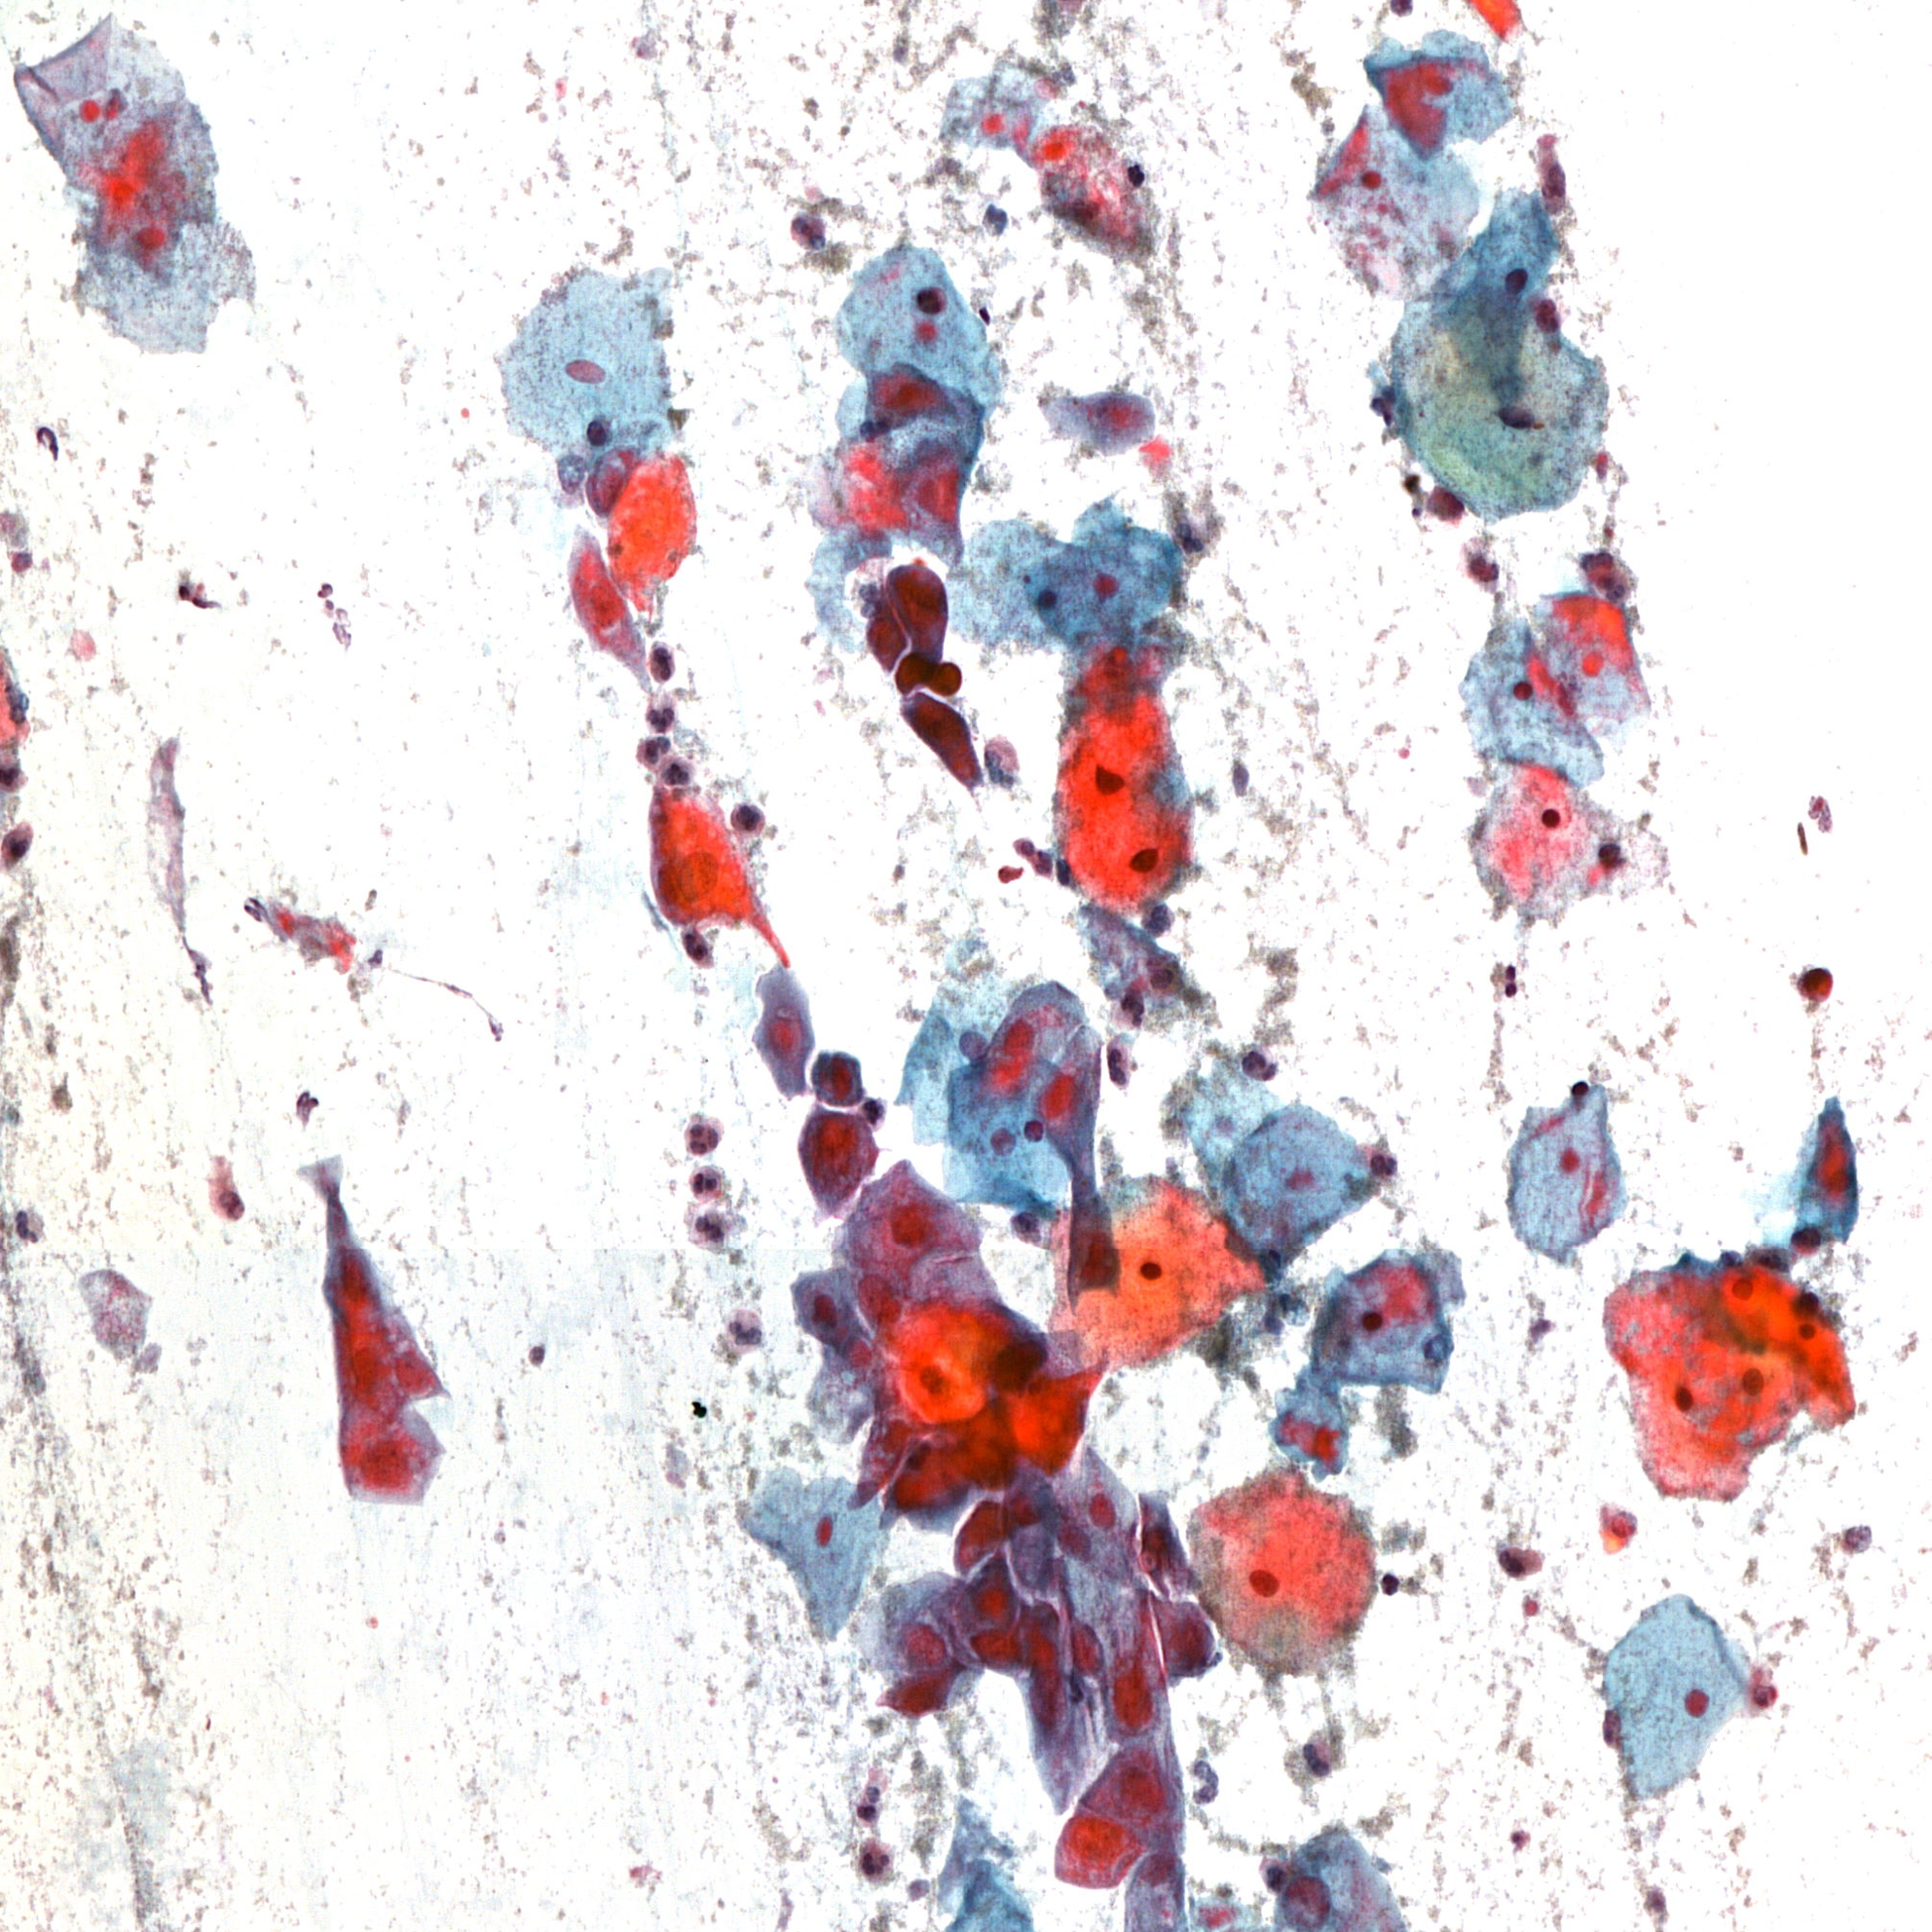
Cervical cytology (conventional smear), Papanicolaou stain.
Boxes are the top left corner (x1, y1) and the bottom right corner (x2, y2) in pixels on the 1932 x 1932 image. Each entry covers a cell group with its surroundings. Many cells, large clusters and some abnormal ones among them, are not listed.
1. Not interpretable: x1=1334, y1=78, x2=1543, y2=288
2. Not interpretable: x1=945, y1=34, x2=1248, y2=355
3. Normal, NILM: x1=0, y1=0, x2=329, y2=438
4. Normal, NILM: x1=1217, y1=1156, x2=1554, y2=1485
5. Normal, NILM: x1=1101, y1=1384, x2=1472, y2=1763
6. Abnormal epithelial cells: x1=854, y1=1741, x2=1119, y2=1932